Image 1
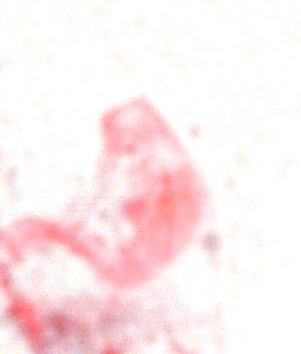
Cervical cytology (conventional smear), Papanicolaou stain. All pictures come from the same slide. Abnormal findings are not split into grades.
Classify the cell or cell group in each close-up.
Read as abnormal cells (epithelial cell abnormality).
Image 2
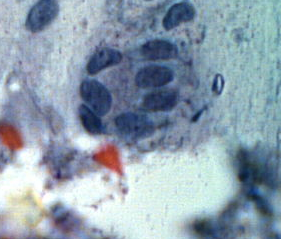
Normal, NILM.
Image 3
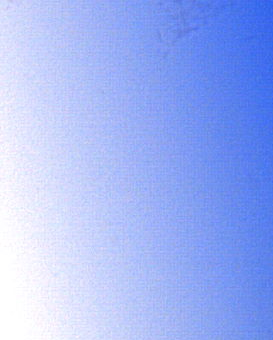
Seen here: not interpretable.
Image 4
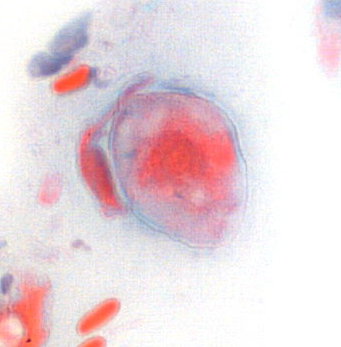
Not interpretable.